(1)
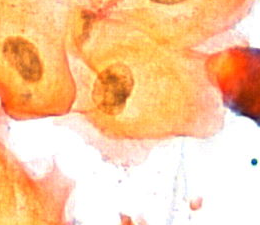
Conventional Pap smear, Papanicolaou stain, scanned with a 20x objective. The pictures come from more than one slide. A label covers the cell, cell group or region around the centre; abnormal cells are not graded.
Screening result: epithelial cell abnormality
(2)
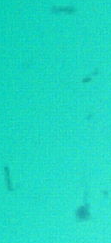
Screening result: not suitable for evaluation
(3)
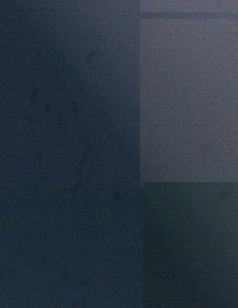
Screening result: not suitable for evaluation